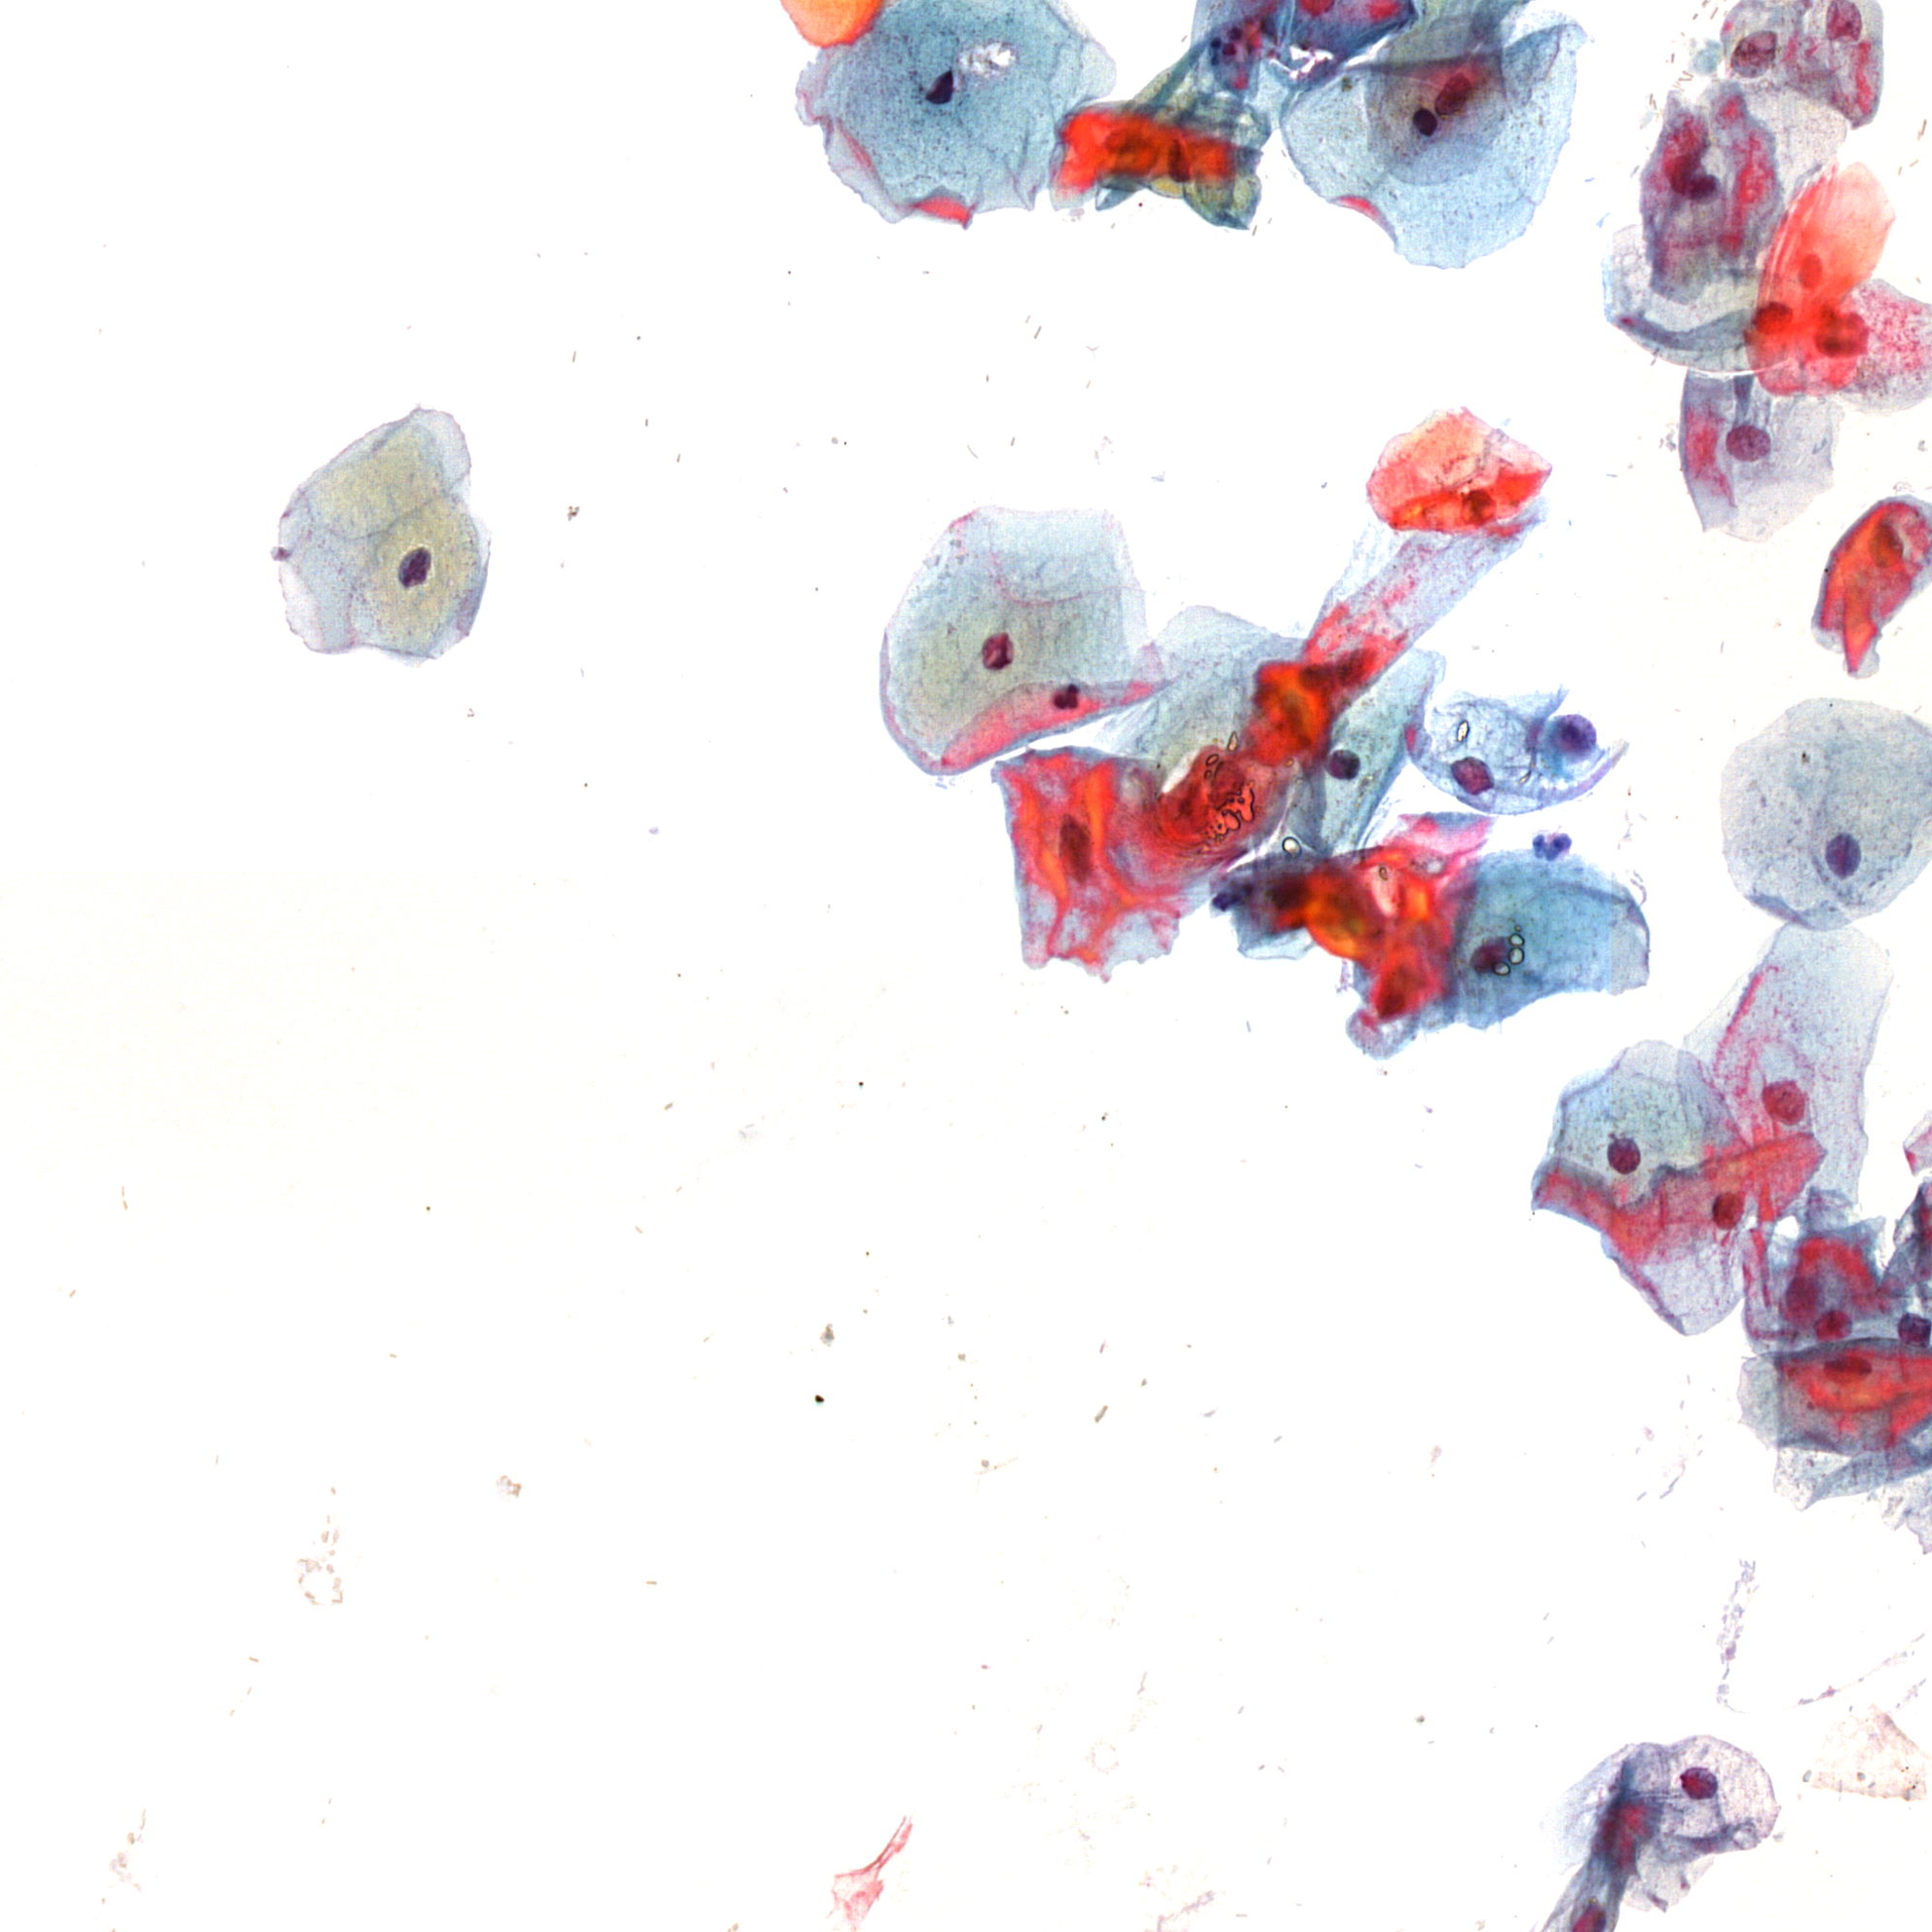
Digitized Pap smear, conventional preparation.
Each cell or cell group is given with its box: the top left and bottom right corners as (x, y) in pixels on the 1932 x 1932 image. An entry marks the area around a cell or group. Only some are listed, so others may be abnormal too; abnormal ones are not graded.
1. Not suitable for evaluation: (705, 0), (1180, 306)
2. Not suitable for evaluation: (1353, 616), (1693, 892)